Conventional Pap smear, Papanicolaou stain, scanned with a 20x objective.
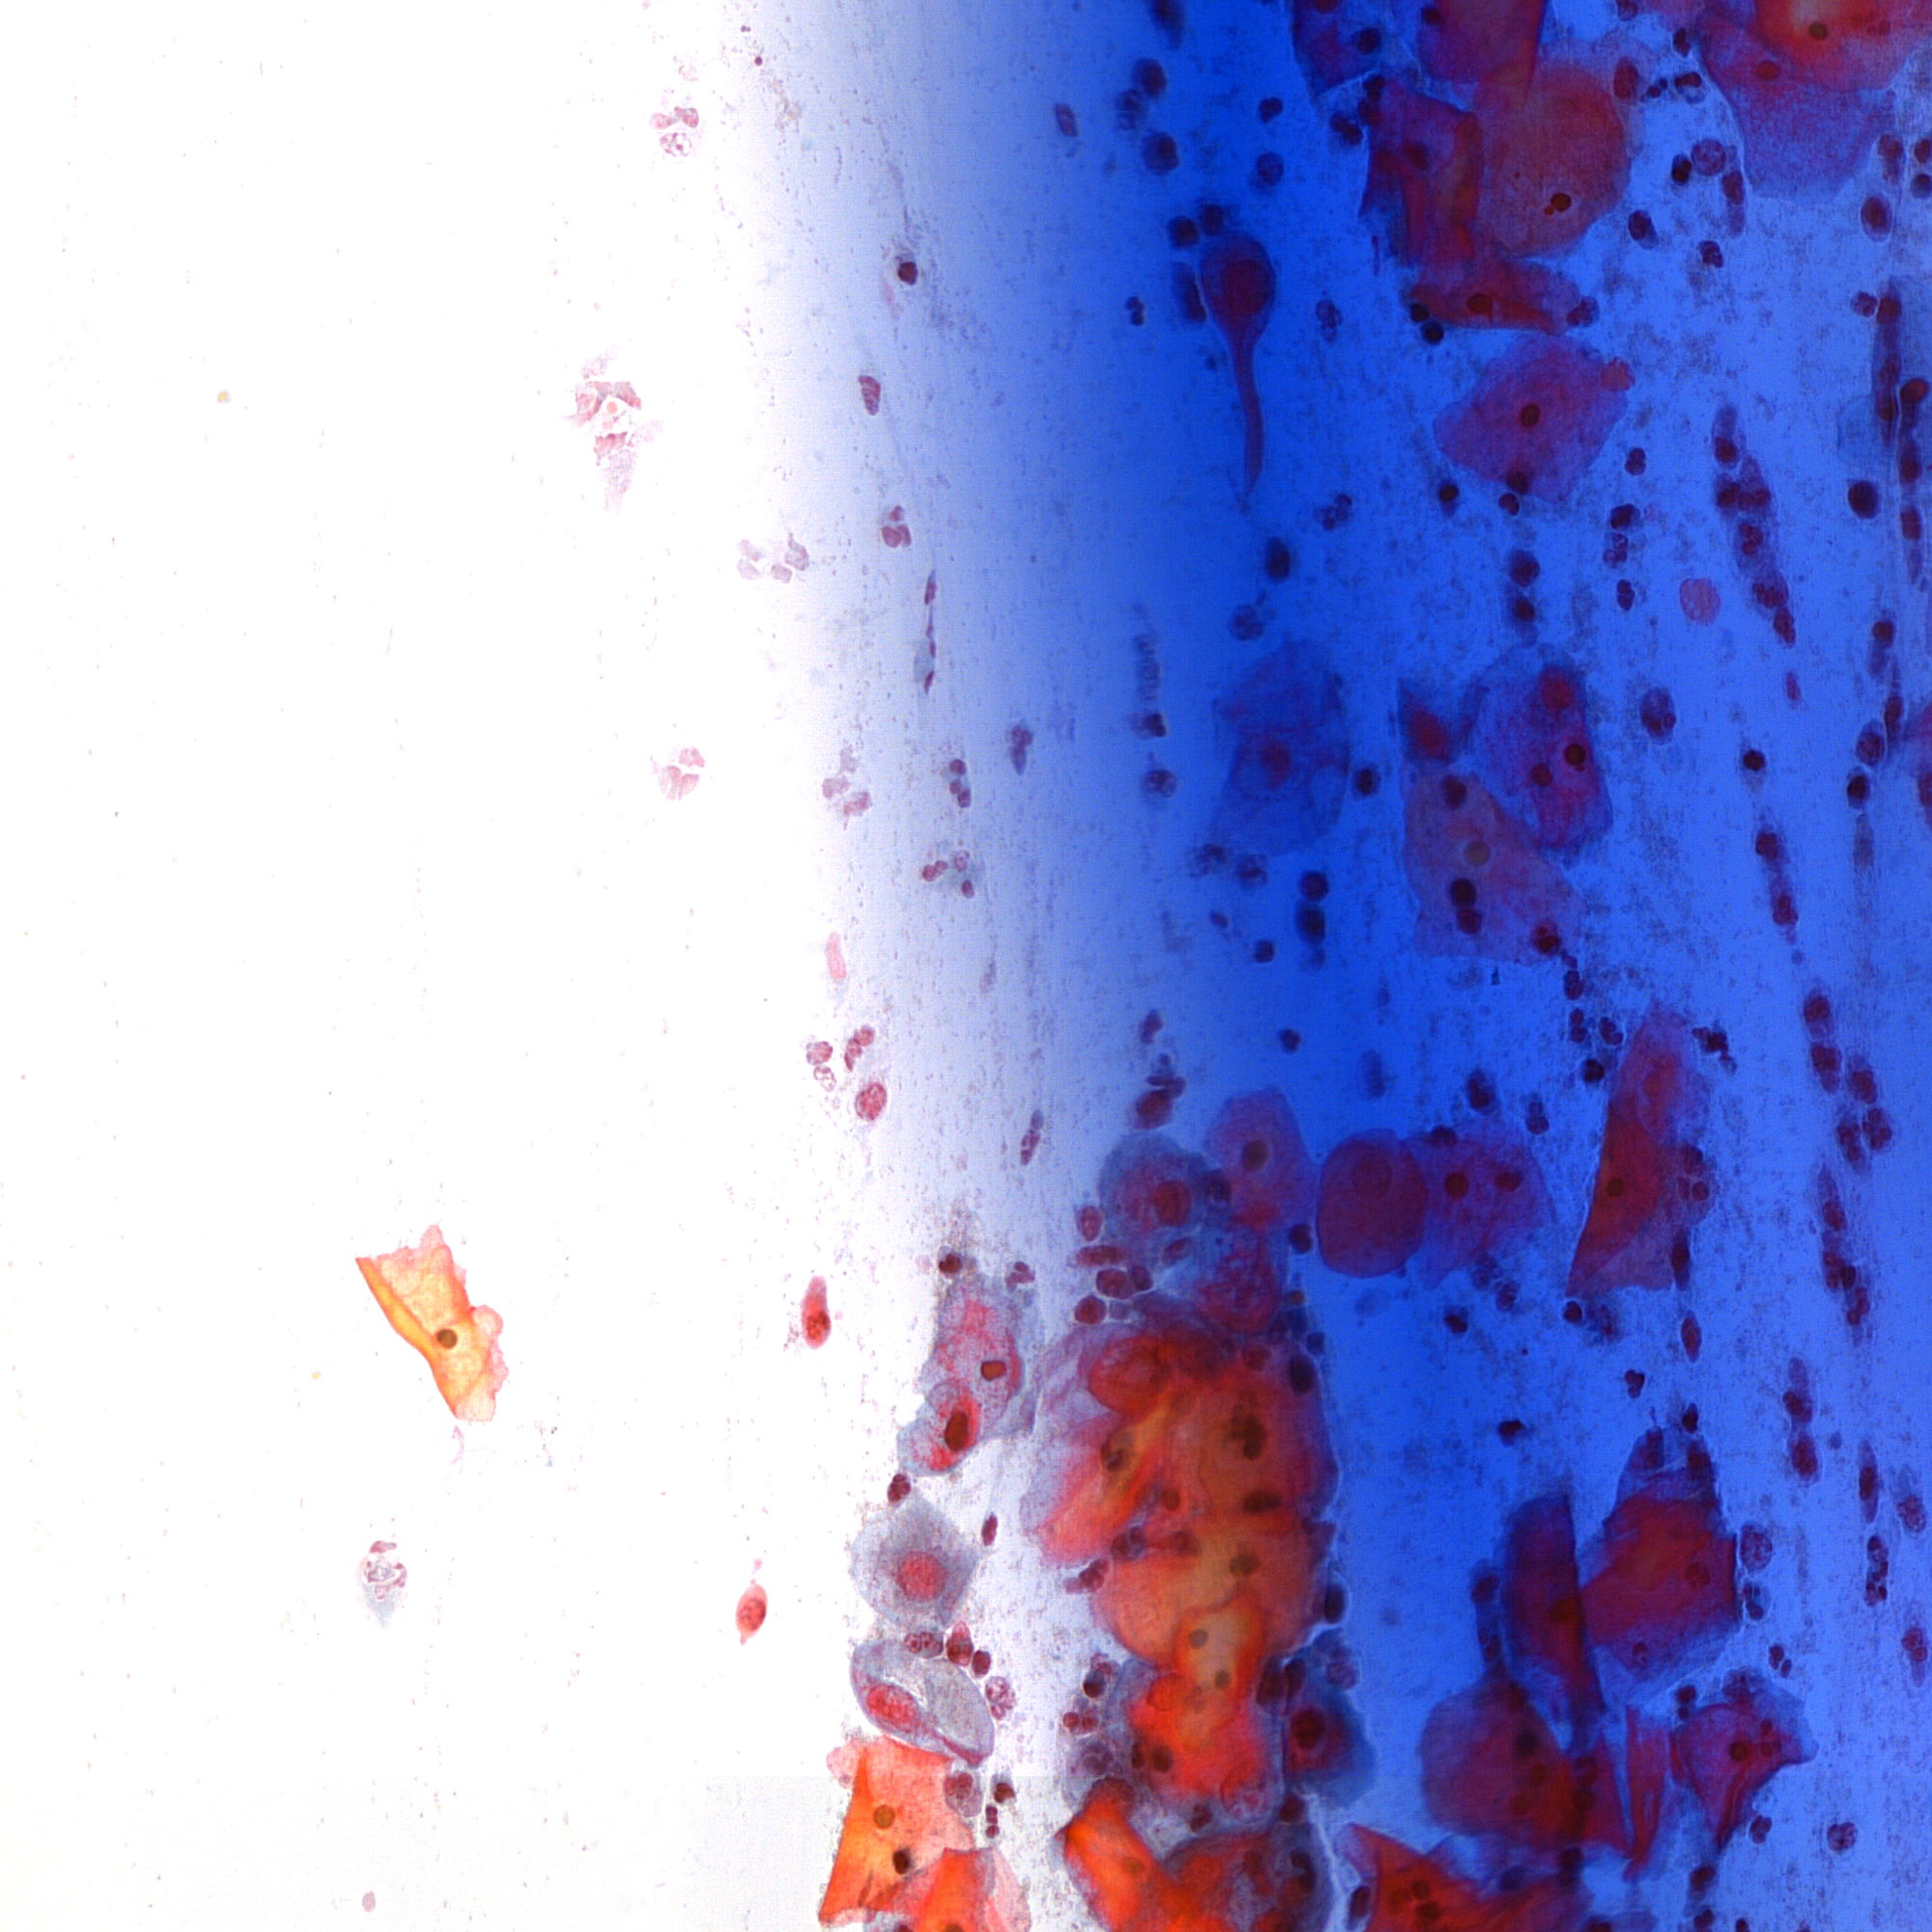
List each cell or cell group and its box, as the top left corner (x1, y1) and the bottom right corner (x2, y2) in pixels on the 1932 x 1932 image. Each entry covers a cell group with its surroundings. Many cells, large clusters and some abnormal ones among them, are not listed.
Not suitable for evaluation at x1=788, y1=89, x2=1027, y2=353